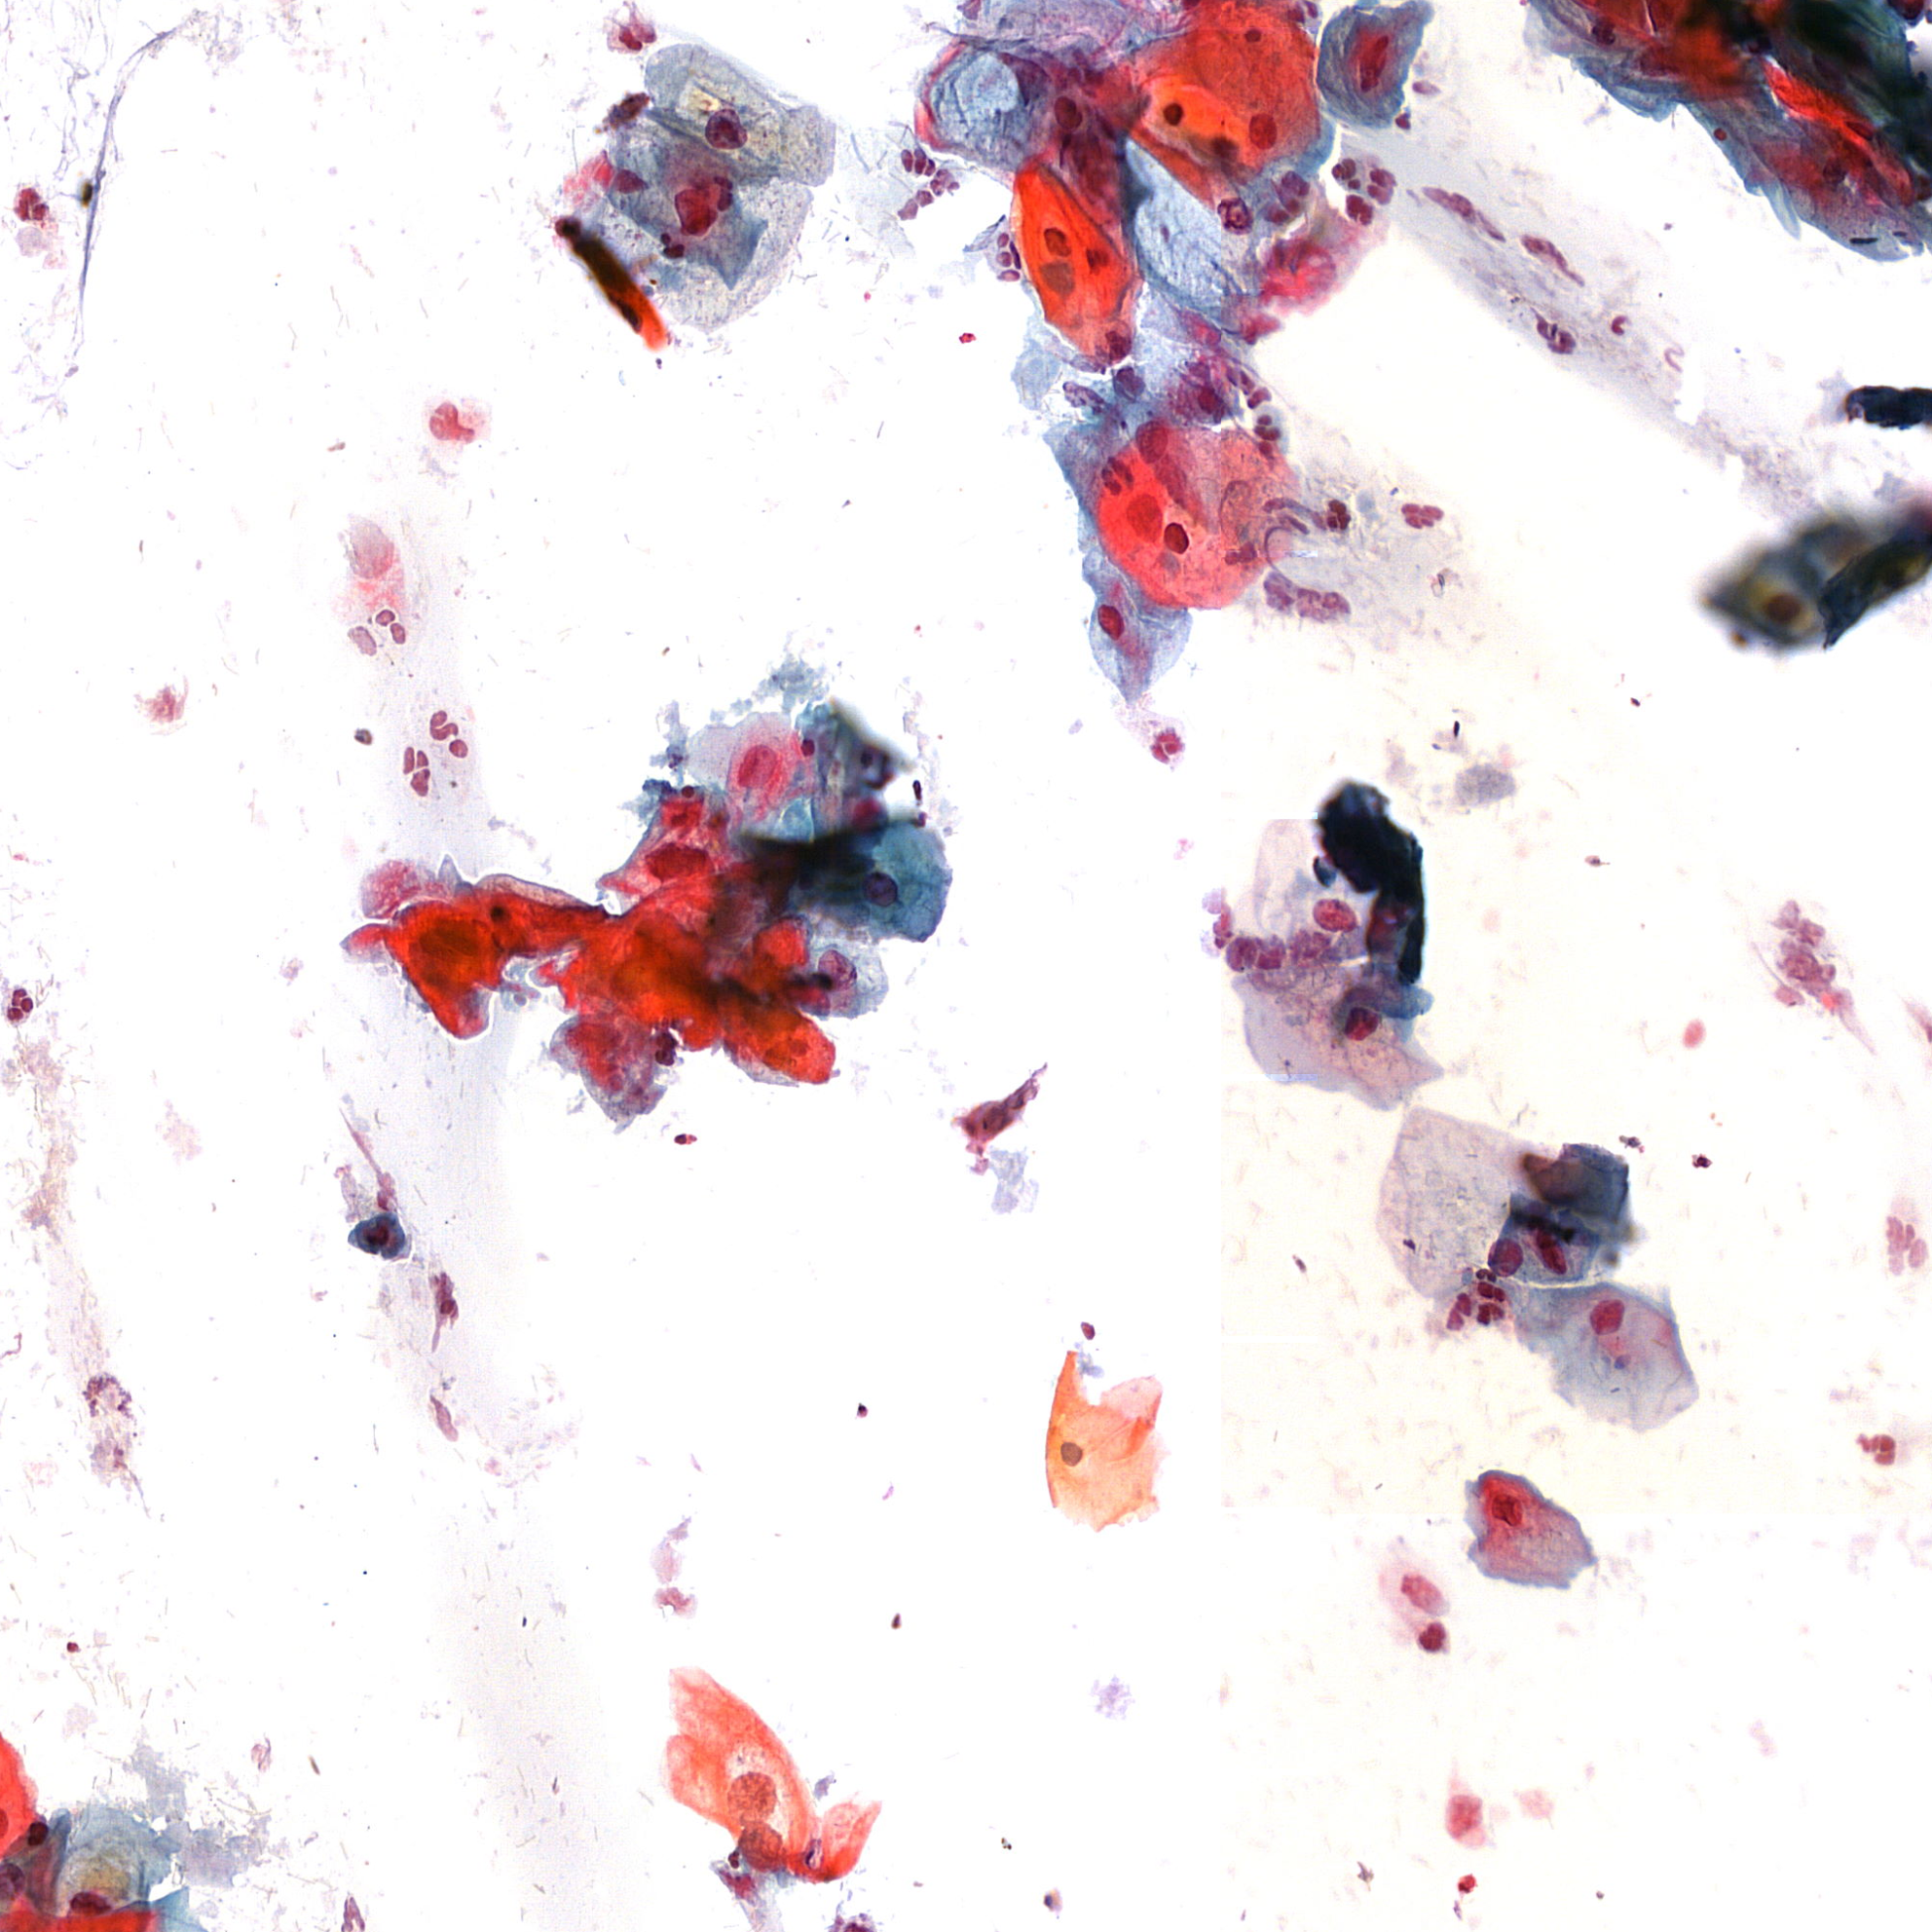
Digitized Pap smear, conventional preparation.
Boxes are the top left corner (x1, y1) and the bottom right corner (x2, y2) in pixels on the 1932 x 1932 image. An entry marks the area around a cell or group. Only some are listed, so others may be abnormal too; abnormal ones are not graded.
- x1=498, y1=0, x2=920, y2=358: abnormal cells (epithelial cell abnormality)